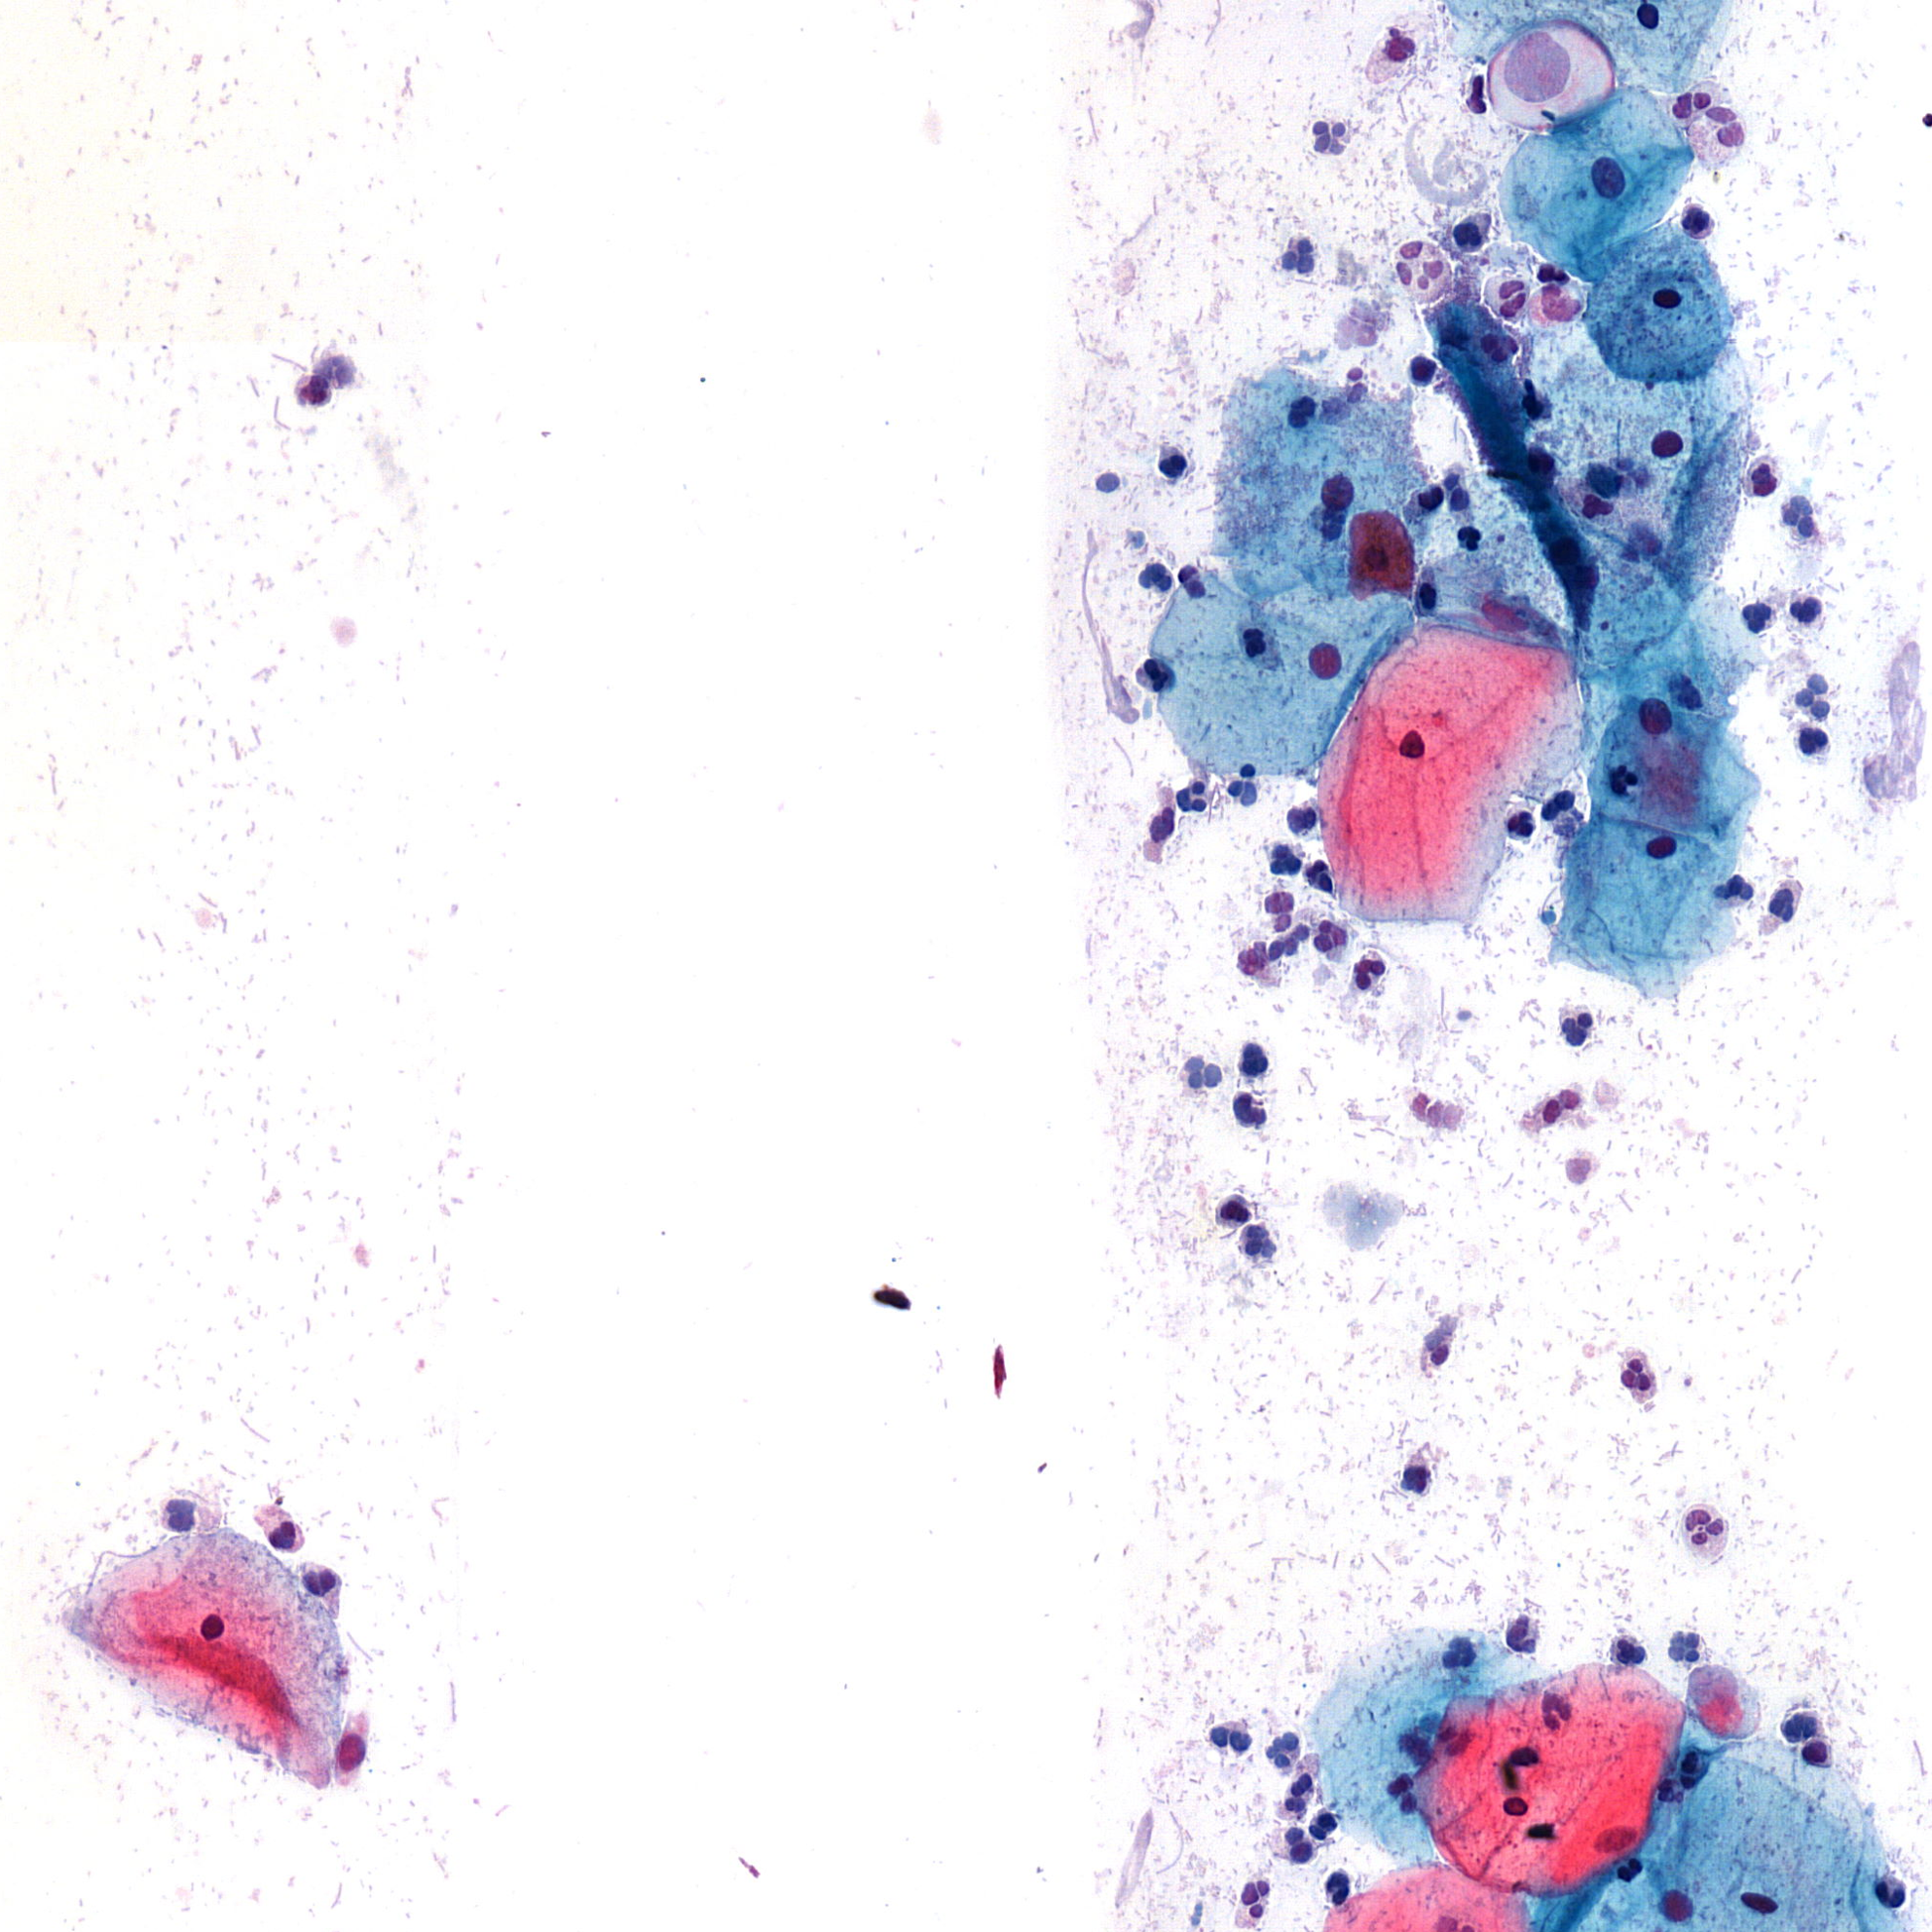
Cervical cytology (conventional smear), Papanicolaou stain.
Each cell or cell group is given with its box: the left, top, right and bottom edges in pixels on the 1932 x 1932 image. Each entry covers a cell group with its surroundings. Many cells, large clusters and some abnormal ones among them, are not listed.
Abnormal cells (epithelial cell abnormality) at left=1358, top=0, right=1801, bottom=170
Normal cells (NILM) at left=1562, top=1694, right=1932, bottom=1932